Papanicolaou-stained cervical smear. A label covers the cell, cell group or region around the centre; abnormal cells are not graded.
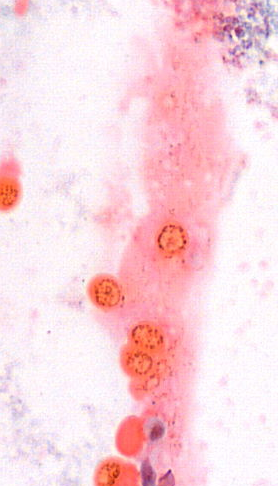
Screening result: not interpretable